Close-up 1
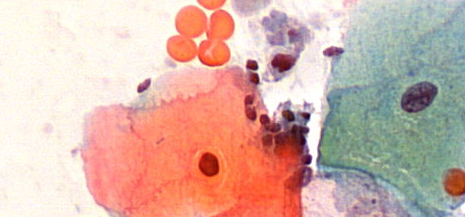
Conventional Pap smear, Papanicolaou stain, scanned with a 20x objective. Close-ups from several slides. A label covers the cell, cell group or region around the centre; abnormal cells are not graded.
Seen here: negative for intraepithelial lesion or malignancy (NILM).
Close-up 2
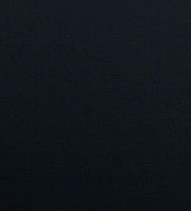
Read as not suitable for evaluation.